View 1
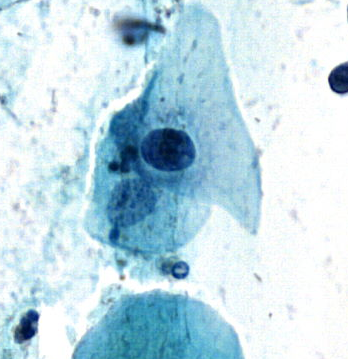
Cervical cytology (conventional smear), Papanicolaou stain.
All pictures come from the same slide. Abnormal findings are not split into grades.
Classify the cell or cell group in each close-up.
Seen here: abnormal cells (epithelial cell abnormality).
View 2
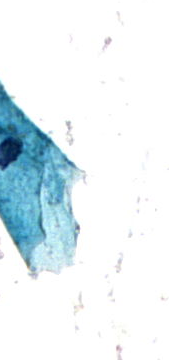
Read as normal cells (NILM).
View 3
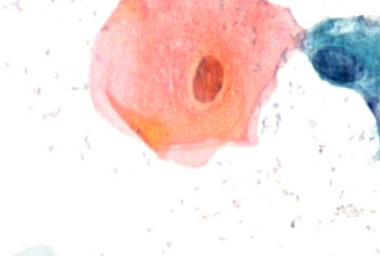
Classified as abnormal cells (epithelial cell abnormality).
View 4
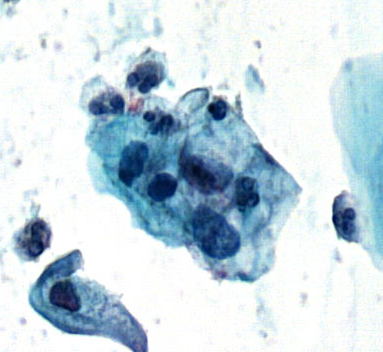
Abnormal cells (epithelial cell abnormality).
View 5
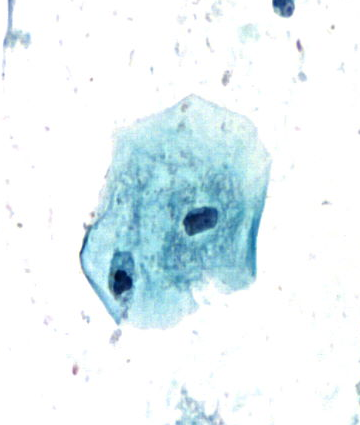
Interpretation: normal cells (NILM).
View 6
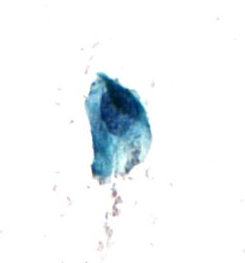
Classified as abnormal cells (epithelial cell abnormality).
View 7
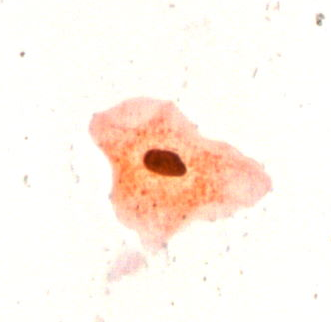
Interpretation: abnormal cells (epithelial cell abnormality).
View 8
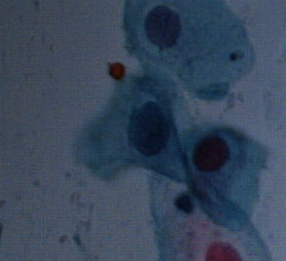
Interpretation: abnormal cells (epithelial cell abnormality).